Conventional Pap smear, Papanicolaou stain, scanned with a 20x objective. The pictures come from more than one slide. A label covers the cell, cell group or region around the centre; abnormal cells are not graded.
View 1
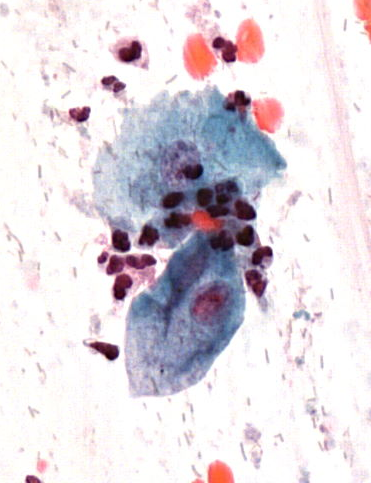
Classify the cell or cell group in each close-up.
Normal, NILM.
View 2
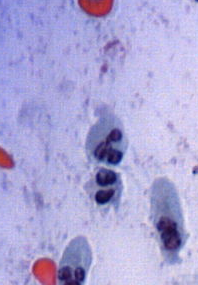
Classified as not suitable for evaluation.
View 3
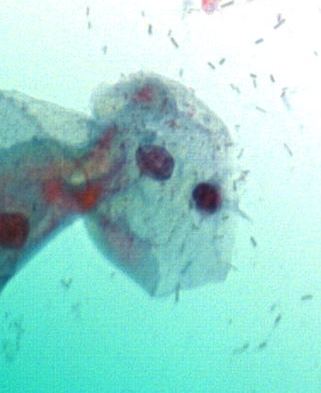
Interpretation: normal, NILM.
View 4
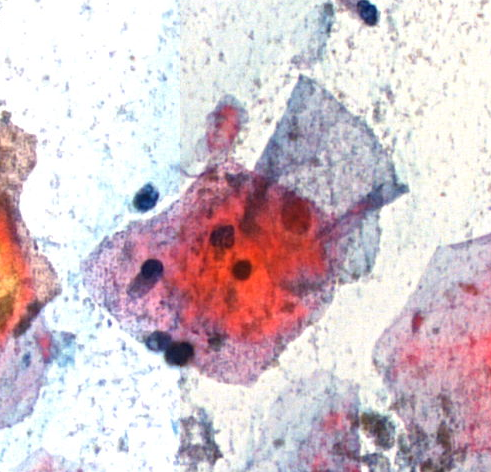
Seen here: normal, NILM.